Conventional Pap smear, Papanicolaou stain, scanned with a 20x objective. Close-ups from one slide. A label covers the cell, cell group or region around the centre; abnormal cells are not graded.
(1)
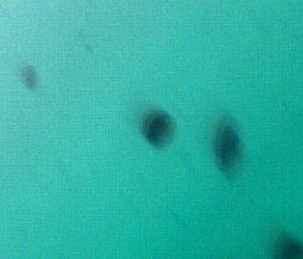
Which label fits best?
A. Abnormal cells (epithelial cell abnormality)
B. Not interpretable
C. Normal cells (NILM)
B. Not interpretable
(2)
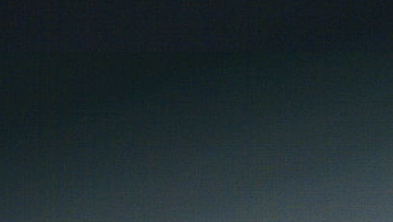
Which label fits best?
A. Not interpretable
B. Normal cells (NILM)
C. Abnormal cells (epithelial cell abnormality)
A. Not interpretable
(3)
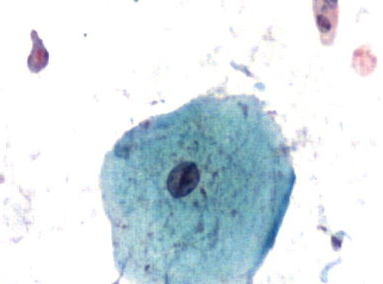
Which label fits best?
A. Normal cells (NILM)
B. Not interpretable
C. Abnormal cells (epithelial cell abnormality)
A. Normal cells (NILM)